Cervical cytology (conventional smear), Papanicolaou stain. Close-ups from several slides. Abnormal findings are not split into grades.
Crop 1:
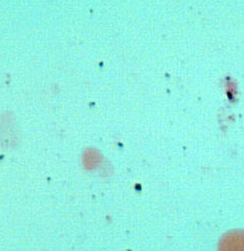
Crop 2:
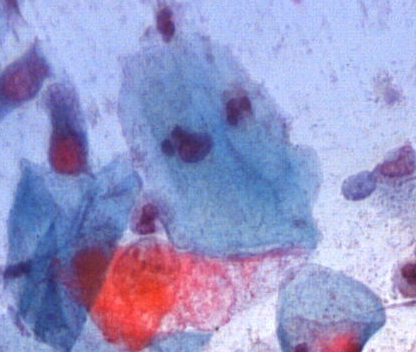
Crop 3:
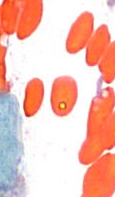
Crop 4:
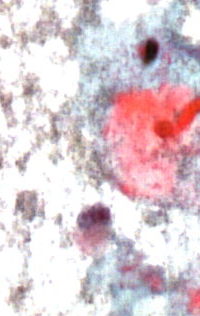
{"crop_1": "not interpretable", "crop_2": "abnormal cells (epithelial cell abnormality)", "crop_3": "not interpretable", "crop_4": "not interpretable"}